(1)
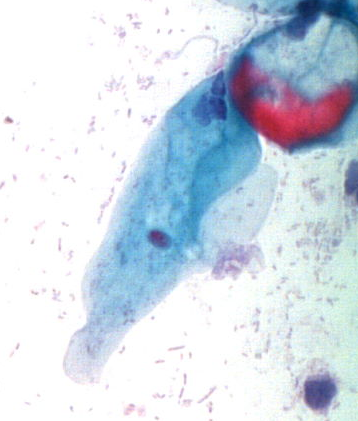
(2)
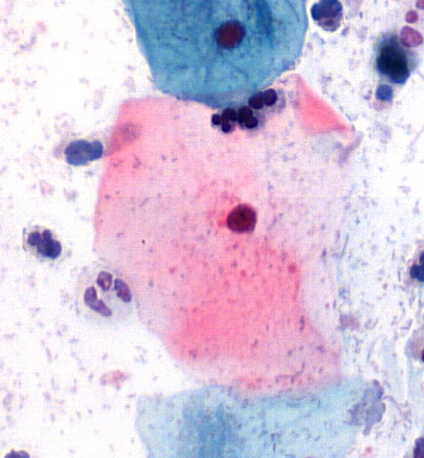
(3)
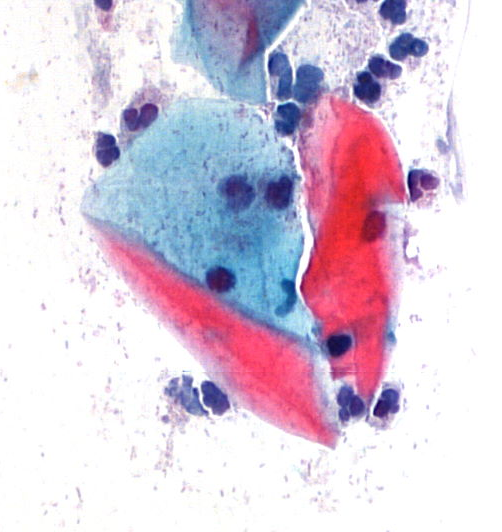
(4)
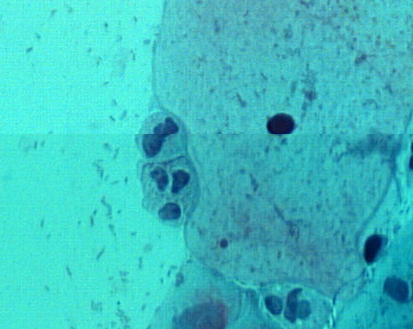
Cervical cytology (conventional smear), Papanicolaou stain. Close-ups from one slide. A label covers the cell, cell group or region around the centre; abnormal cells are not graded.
Image 1: normal cells (NILM)
Image 2: normal cells (NILM)
Image 3: normal cells (NILM)
Image 4: normal cells (NILM)